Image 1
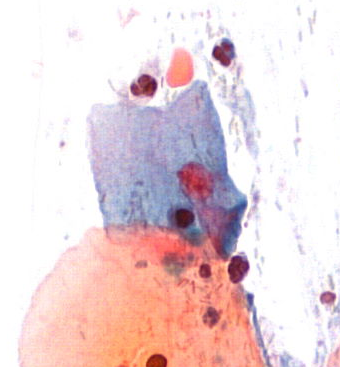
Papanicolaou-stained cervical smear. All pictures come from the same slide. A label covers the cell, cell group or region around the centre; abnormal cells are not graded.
{"screening_result": "normal cells (NILM)"}
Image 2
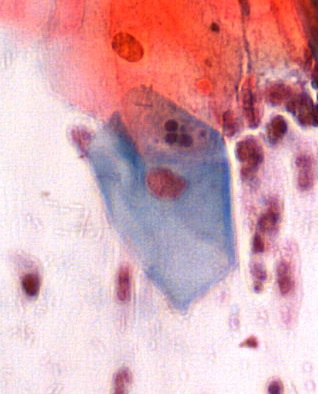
{"screening_result": "normal cells (NILM)"}